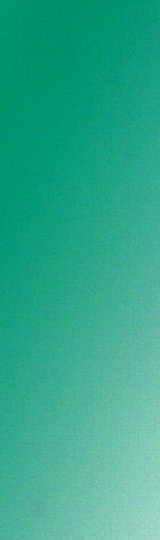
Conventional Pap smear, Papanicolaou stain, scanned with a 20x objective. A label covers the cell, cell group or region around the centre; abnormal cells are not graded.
{"screening_result": "not interpretable"}